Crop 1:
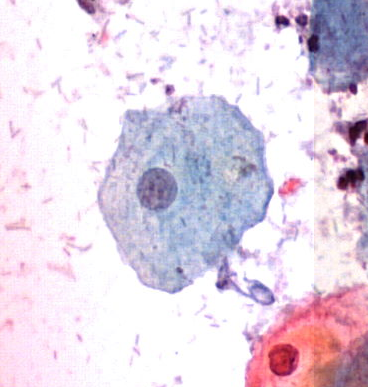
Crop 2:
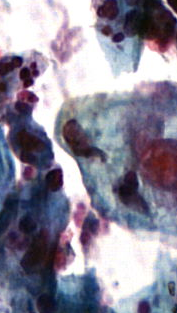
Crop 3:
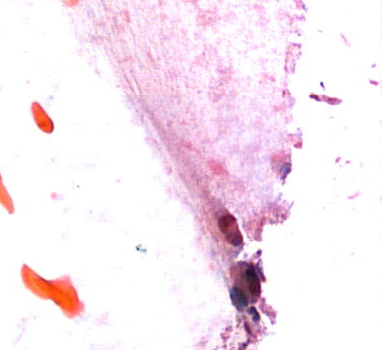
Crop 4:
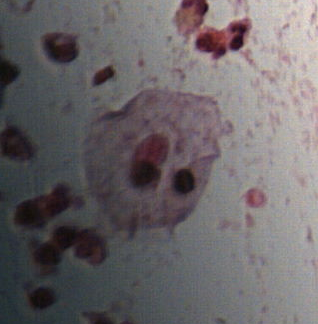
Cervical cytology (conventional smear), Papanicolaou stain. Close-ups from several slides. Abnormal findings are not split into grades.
Crop 1: negative for intraepithelial lesion or malignancy (NILM)
Crop 2: epithelial cell abnormality
Crop 3: not suitable for evaluation
Crop 4: negative for intraepithelial lesion or malignancy (NILM)